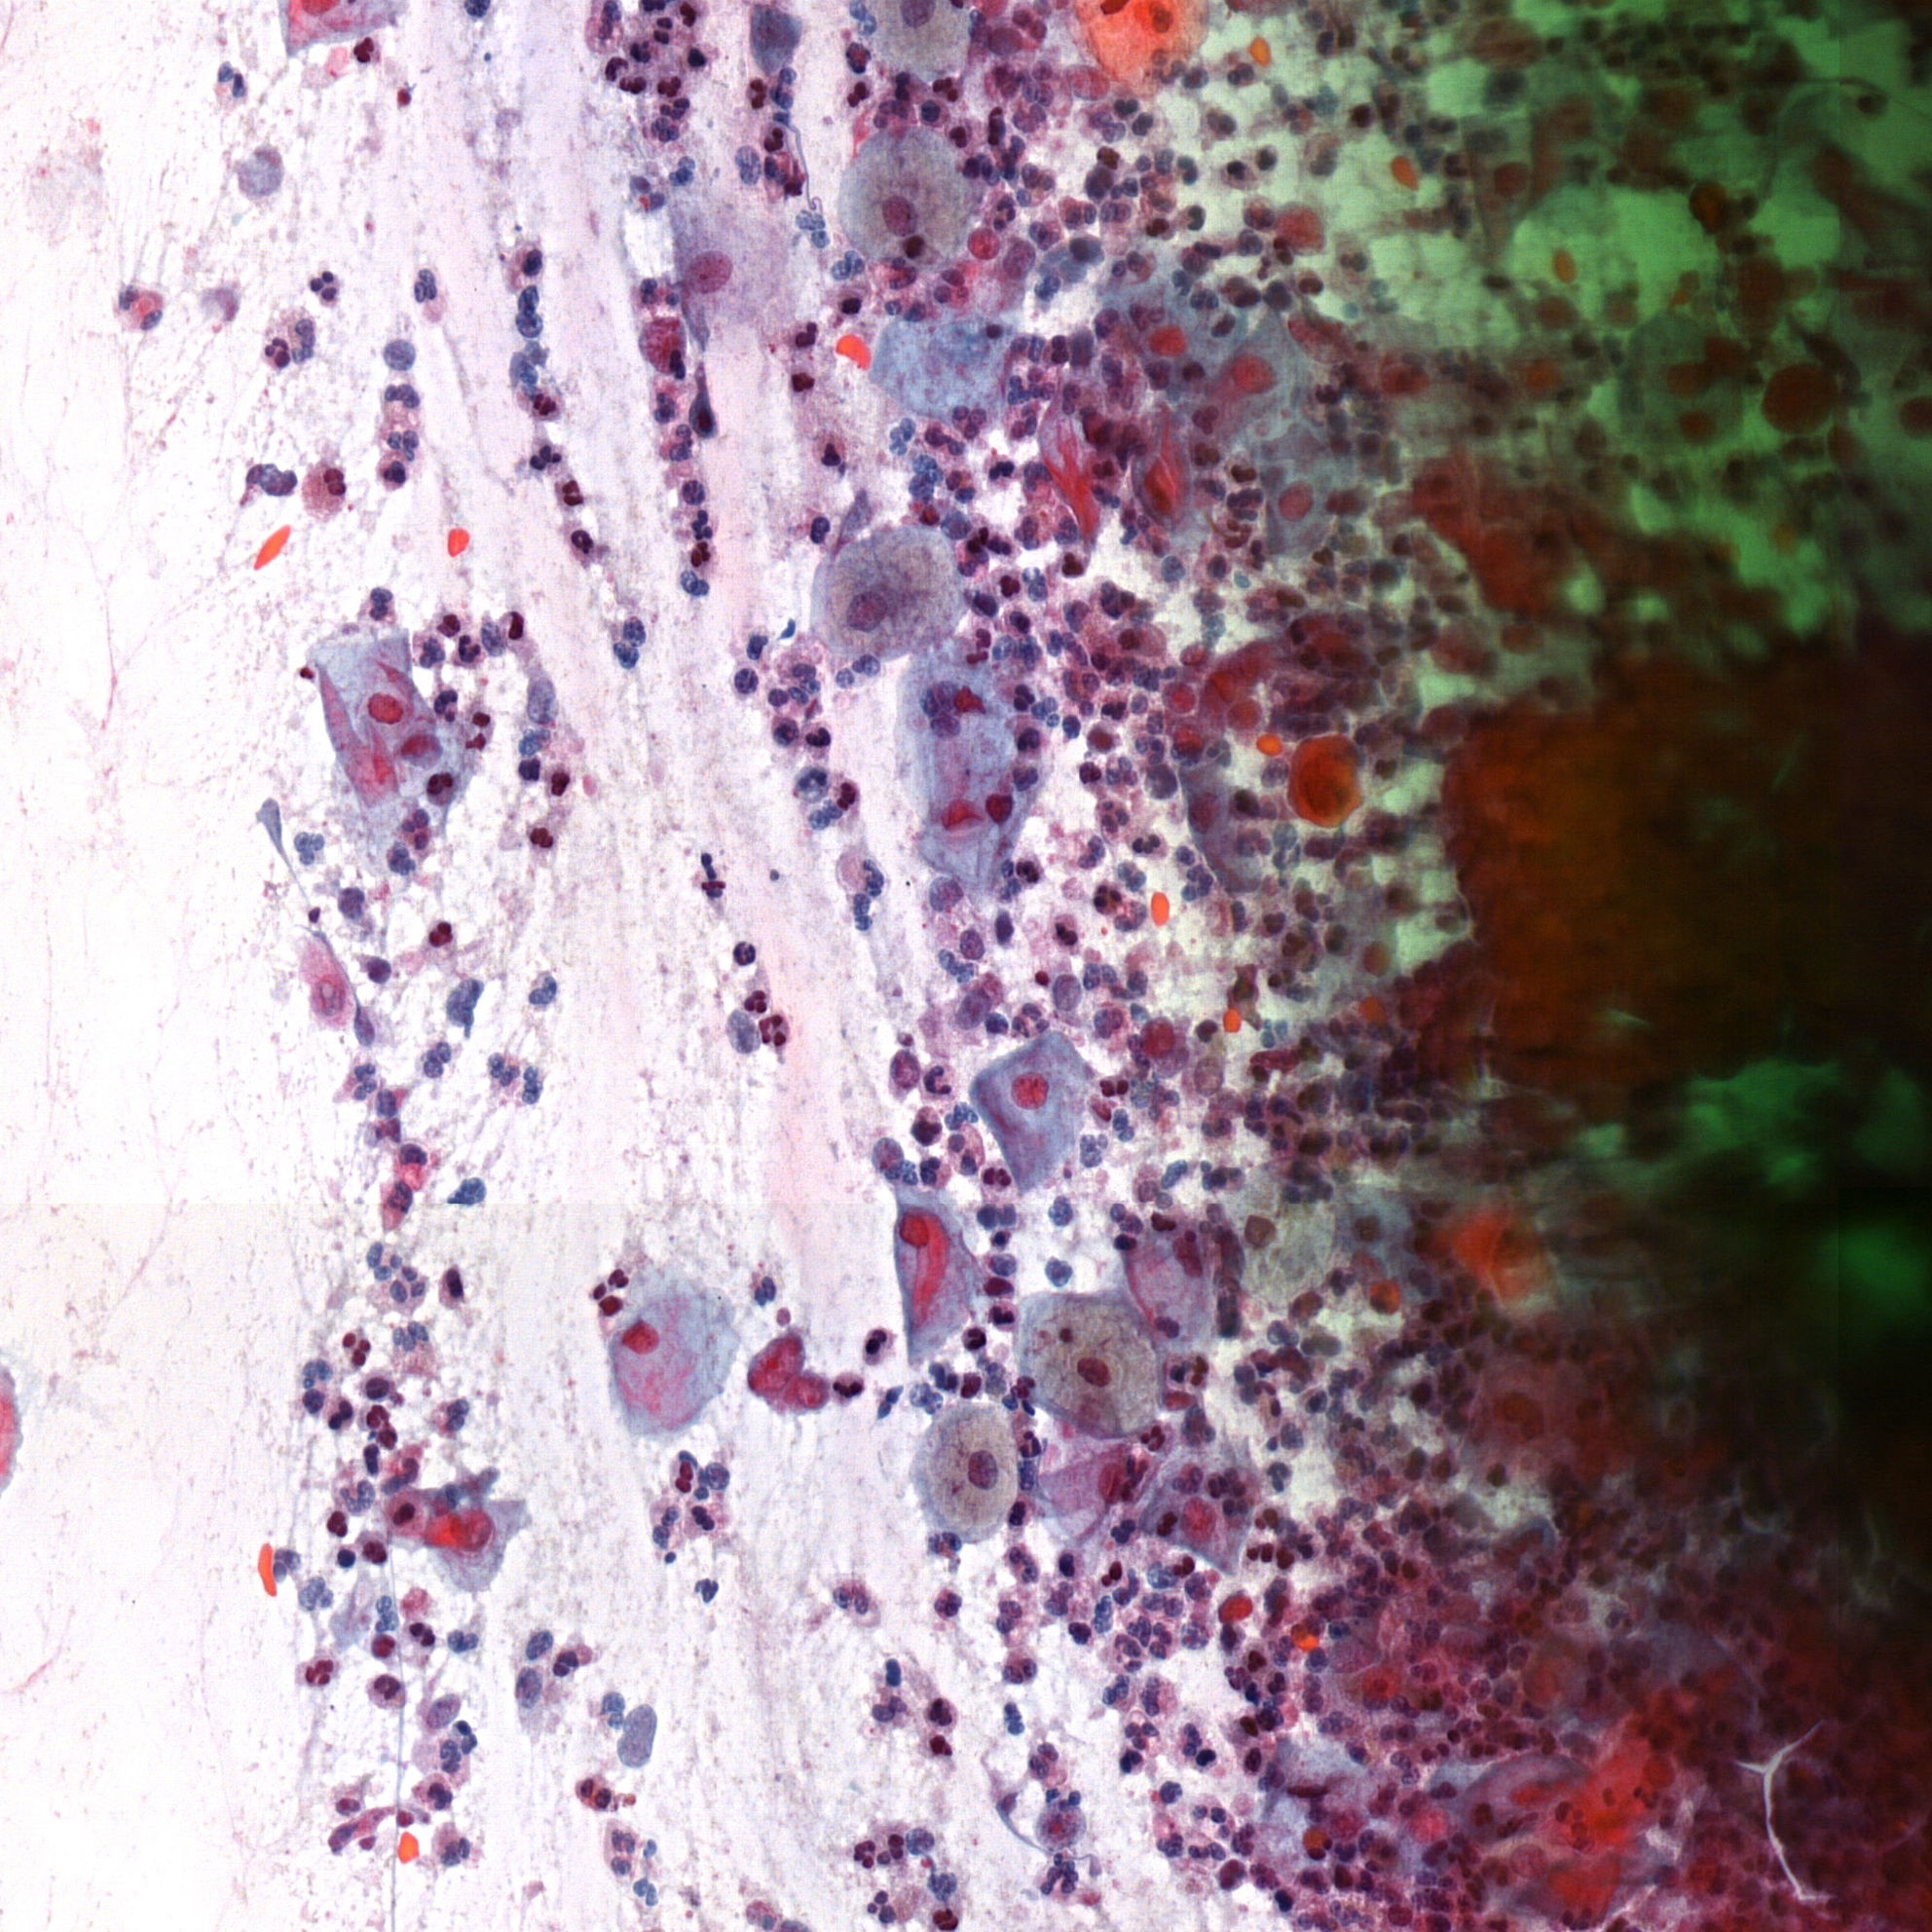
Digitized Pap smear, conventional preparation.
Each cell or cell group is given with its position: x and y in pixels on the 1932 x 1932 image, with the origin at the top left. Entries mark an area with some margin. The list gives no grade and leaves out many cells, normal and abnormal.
- x=346, y=16: not interpretable
- x=803, y=350: normal, NILM
- x=966, y=378: not interpretable
- x=1110, y=510: not interpretable
- x=1242, y=706: epithelial cell abnormality
- x=566, y=736: not interpretable
- x=819, y=754: not interpretable
- x=1298, y=775: epithelial cell abnormality
- x=1539, y=838: not interpretable
- x=669, y=1344: normal, NILM
- x=992, y=1468: normal, NILM
- x=1400, y=1701: not interpretable
- x=1565, y=1793: not interpretable